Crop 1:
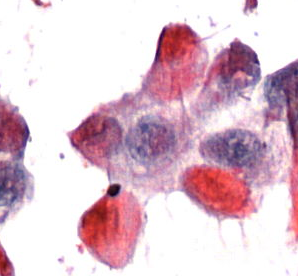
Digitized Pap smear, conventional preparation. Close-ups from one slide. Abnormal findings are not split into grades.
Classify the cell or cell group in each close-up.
Interpretation: abnormal epithelial cells.
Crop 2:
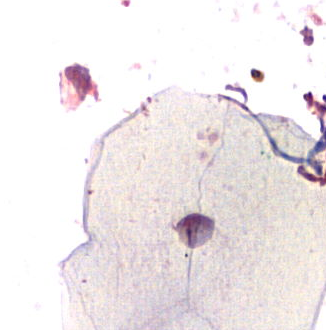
Read as normal cells (NILM).
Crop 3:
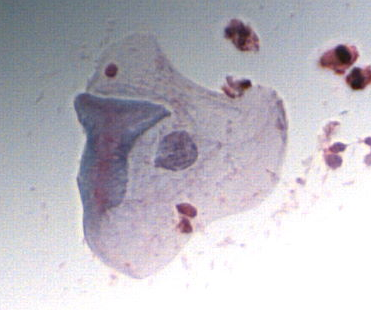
Read as normal cells (NILM).
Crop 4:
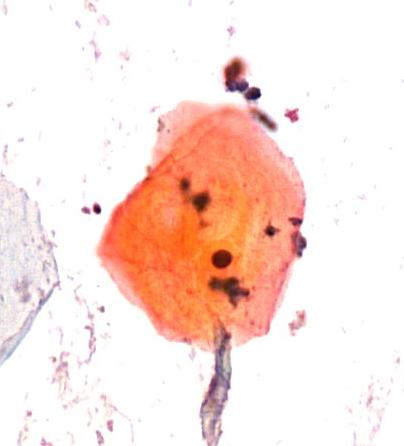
Classified as normal cells (NILM).